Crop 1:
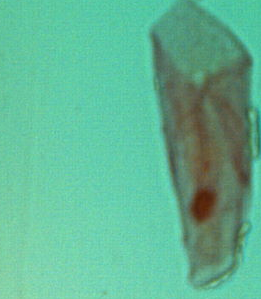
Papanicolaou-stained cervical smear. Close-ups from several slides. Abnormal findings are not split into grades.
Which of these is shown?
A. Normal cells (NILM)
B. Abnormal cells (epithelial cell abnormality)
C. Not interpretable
C. Not interpretable
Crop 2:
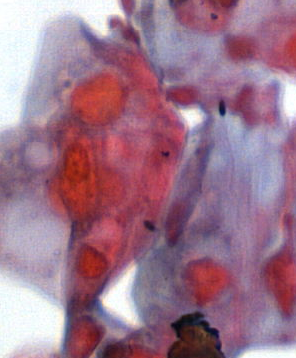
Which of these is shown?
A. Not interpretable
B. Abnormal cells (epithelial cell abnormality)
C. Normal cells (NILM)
B. Abnormal cells (epithelial cell abnormality)
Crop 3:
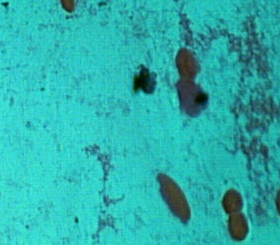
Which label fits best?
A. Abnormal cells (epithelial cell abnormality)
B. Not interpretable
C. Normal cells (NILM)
B. Not interpretable